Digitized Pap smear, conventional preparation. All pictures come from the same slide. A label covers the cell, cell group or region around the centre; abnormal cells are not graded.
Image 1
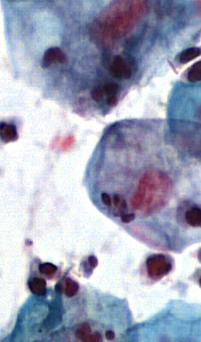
Read as negative for intraepithelial lesion or malignancy (NILM).
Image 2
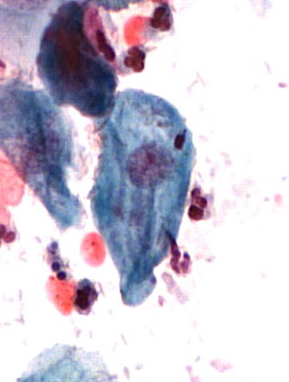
Read as negative for intraepithelial lesion or malignancy (NILM).
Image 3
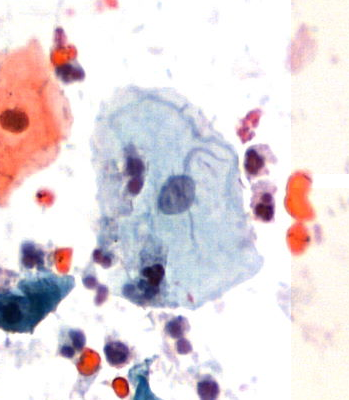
Seen here: negative for intraepithelial lesion or malignancy (NILM).